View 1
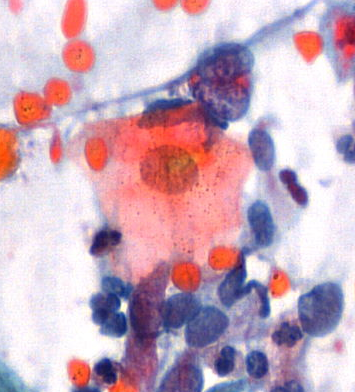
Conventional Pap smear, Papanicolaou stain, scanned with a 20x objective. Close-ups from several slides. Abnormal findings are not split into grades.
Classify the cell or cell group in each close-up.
Seen here: abnormal cells (epithelial cell abnormality).
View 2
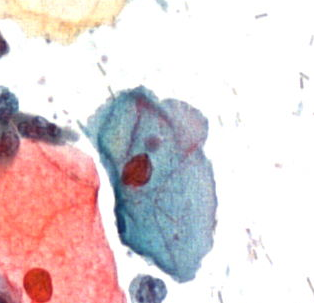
Seen here: normal, NILM.
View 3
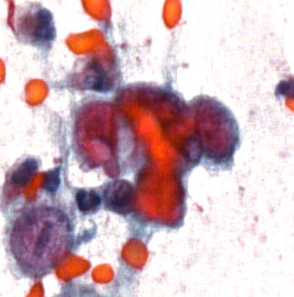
Interpretation: abnormal cells (epithelial cell abnormality).
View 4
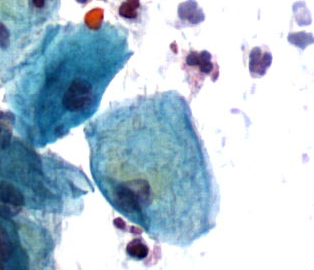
Classified as normal, NILM.
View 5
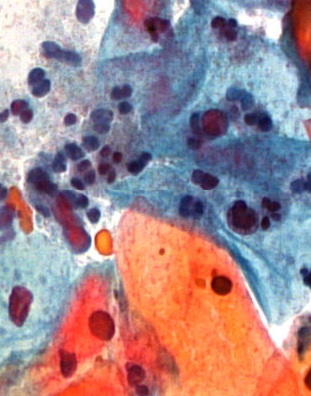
Classified as normal, NILM.